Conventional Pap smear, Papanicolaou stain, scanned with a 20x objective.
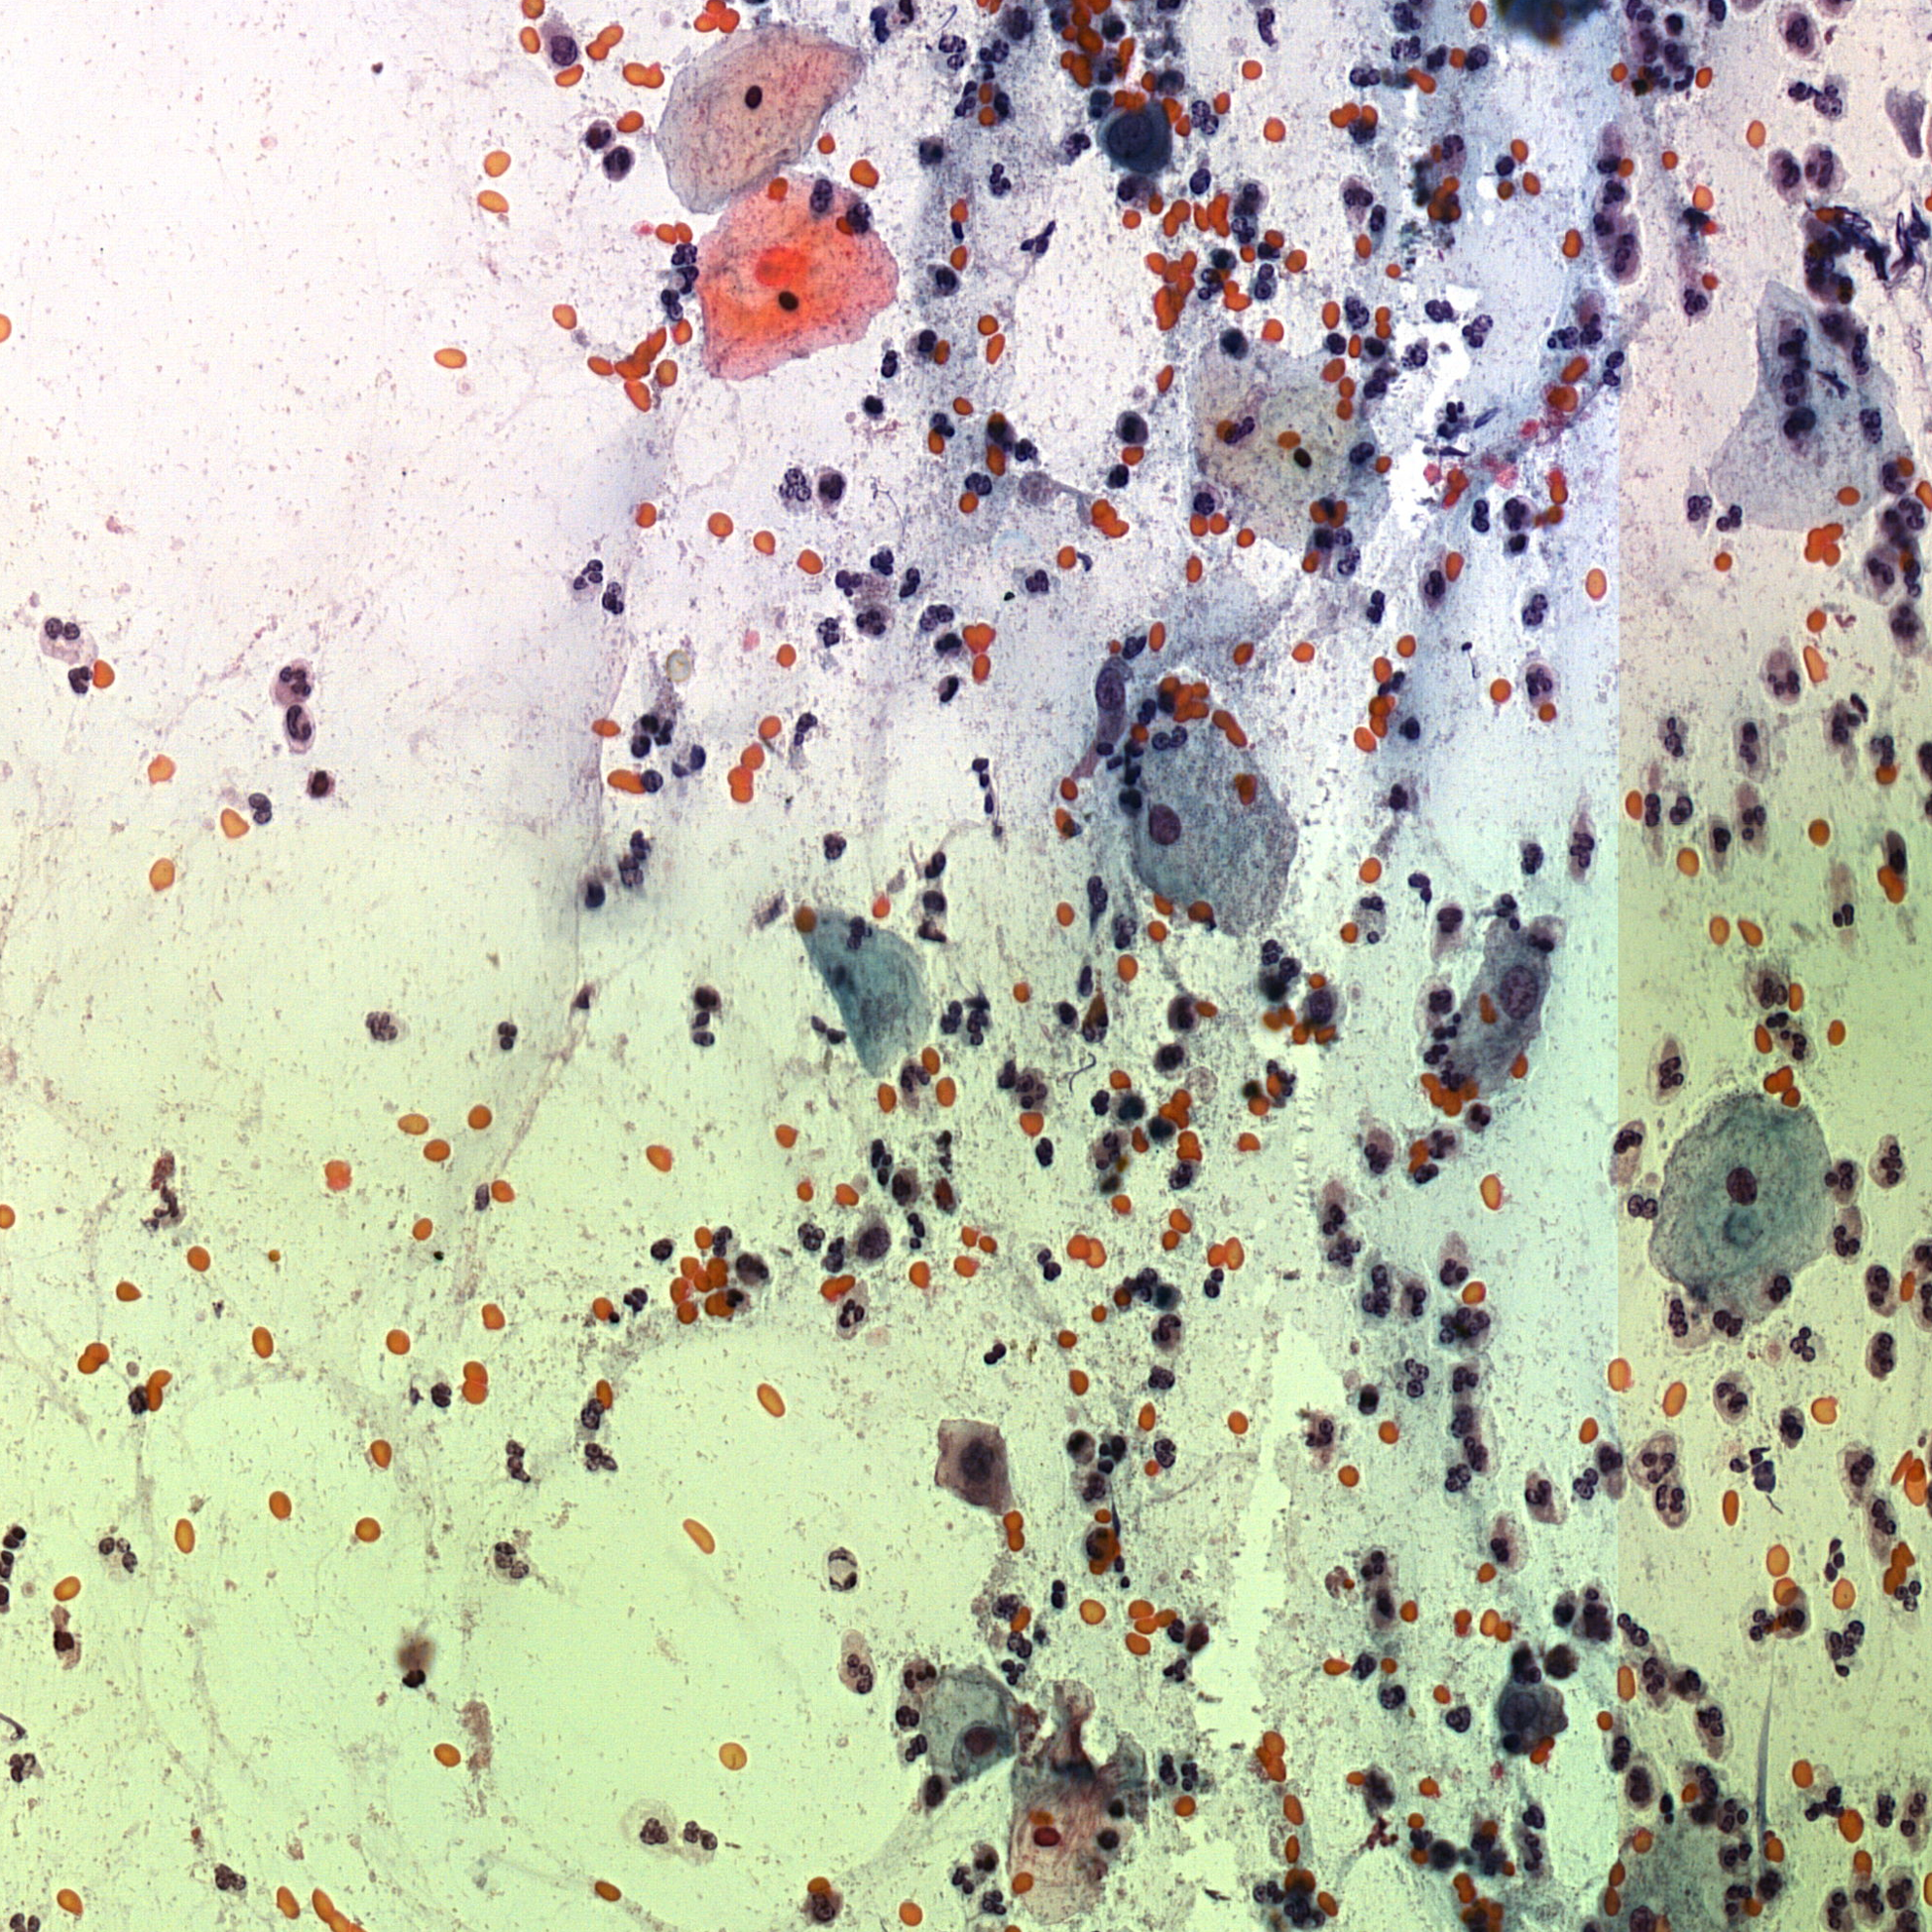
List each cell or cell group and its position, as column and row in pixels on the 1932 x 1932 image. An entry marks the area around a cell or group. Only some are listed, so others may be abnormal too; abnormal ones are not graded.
No epithelial abnormality (NILM) at column 1238, row 436
No epithelial abnormality (NILM) at column 1189, row 831
No epithelial abnormality (NILM) at column 1760, row 1137
No epithelial abnormality (NILM) at column 1067, row 1820